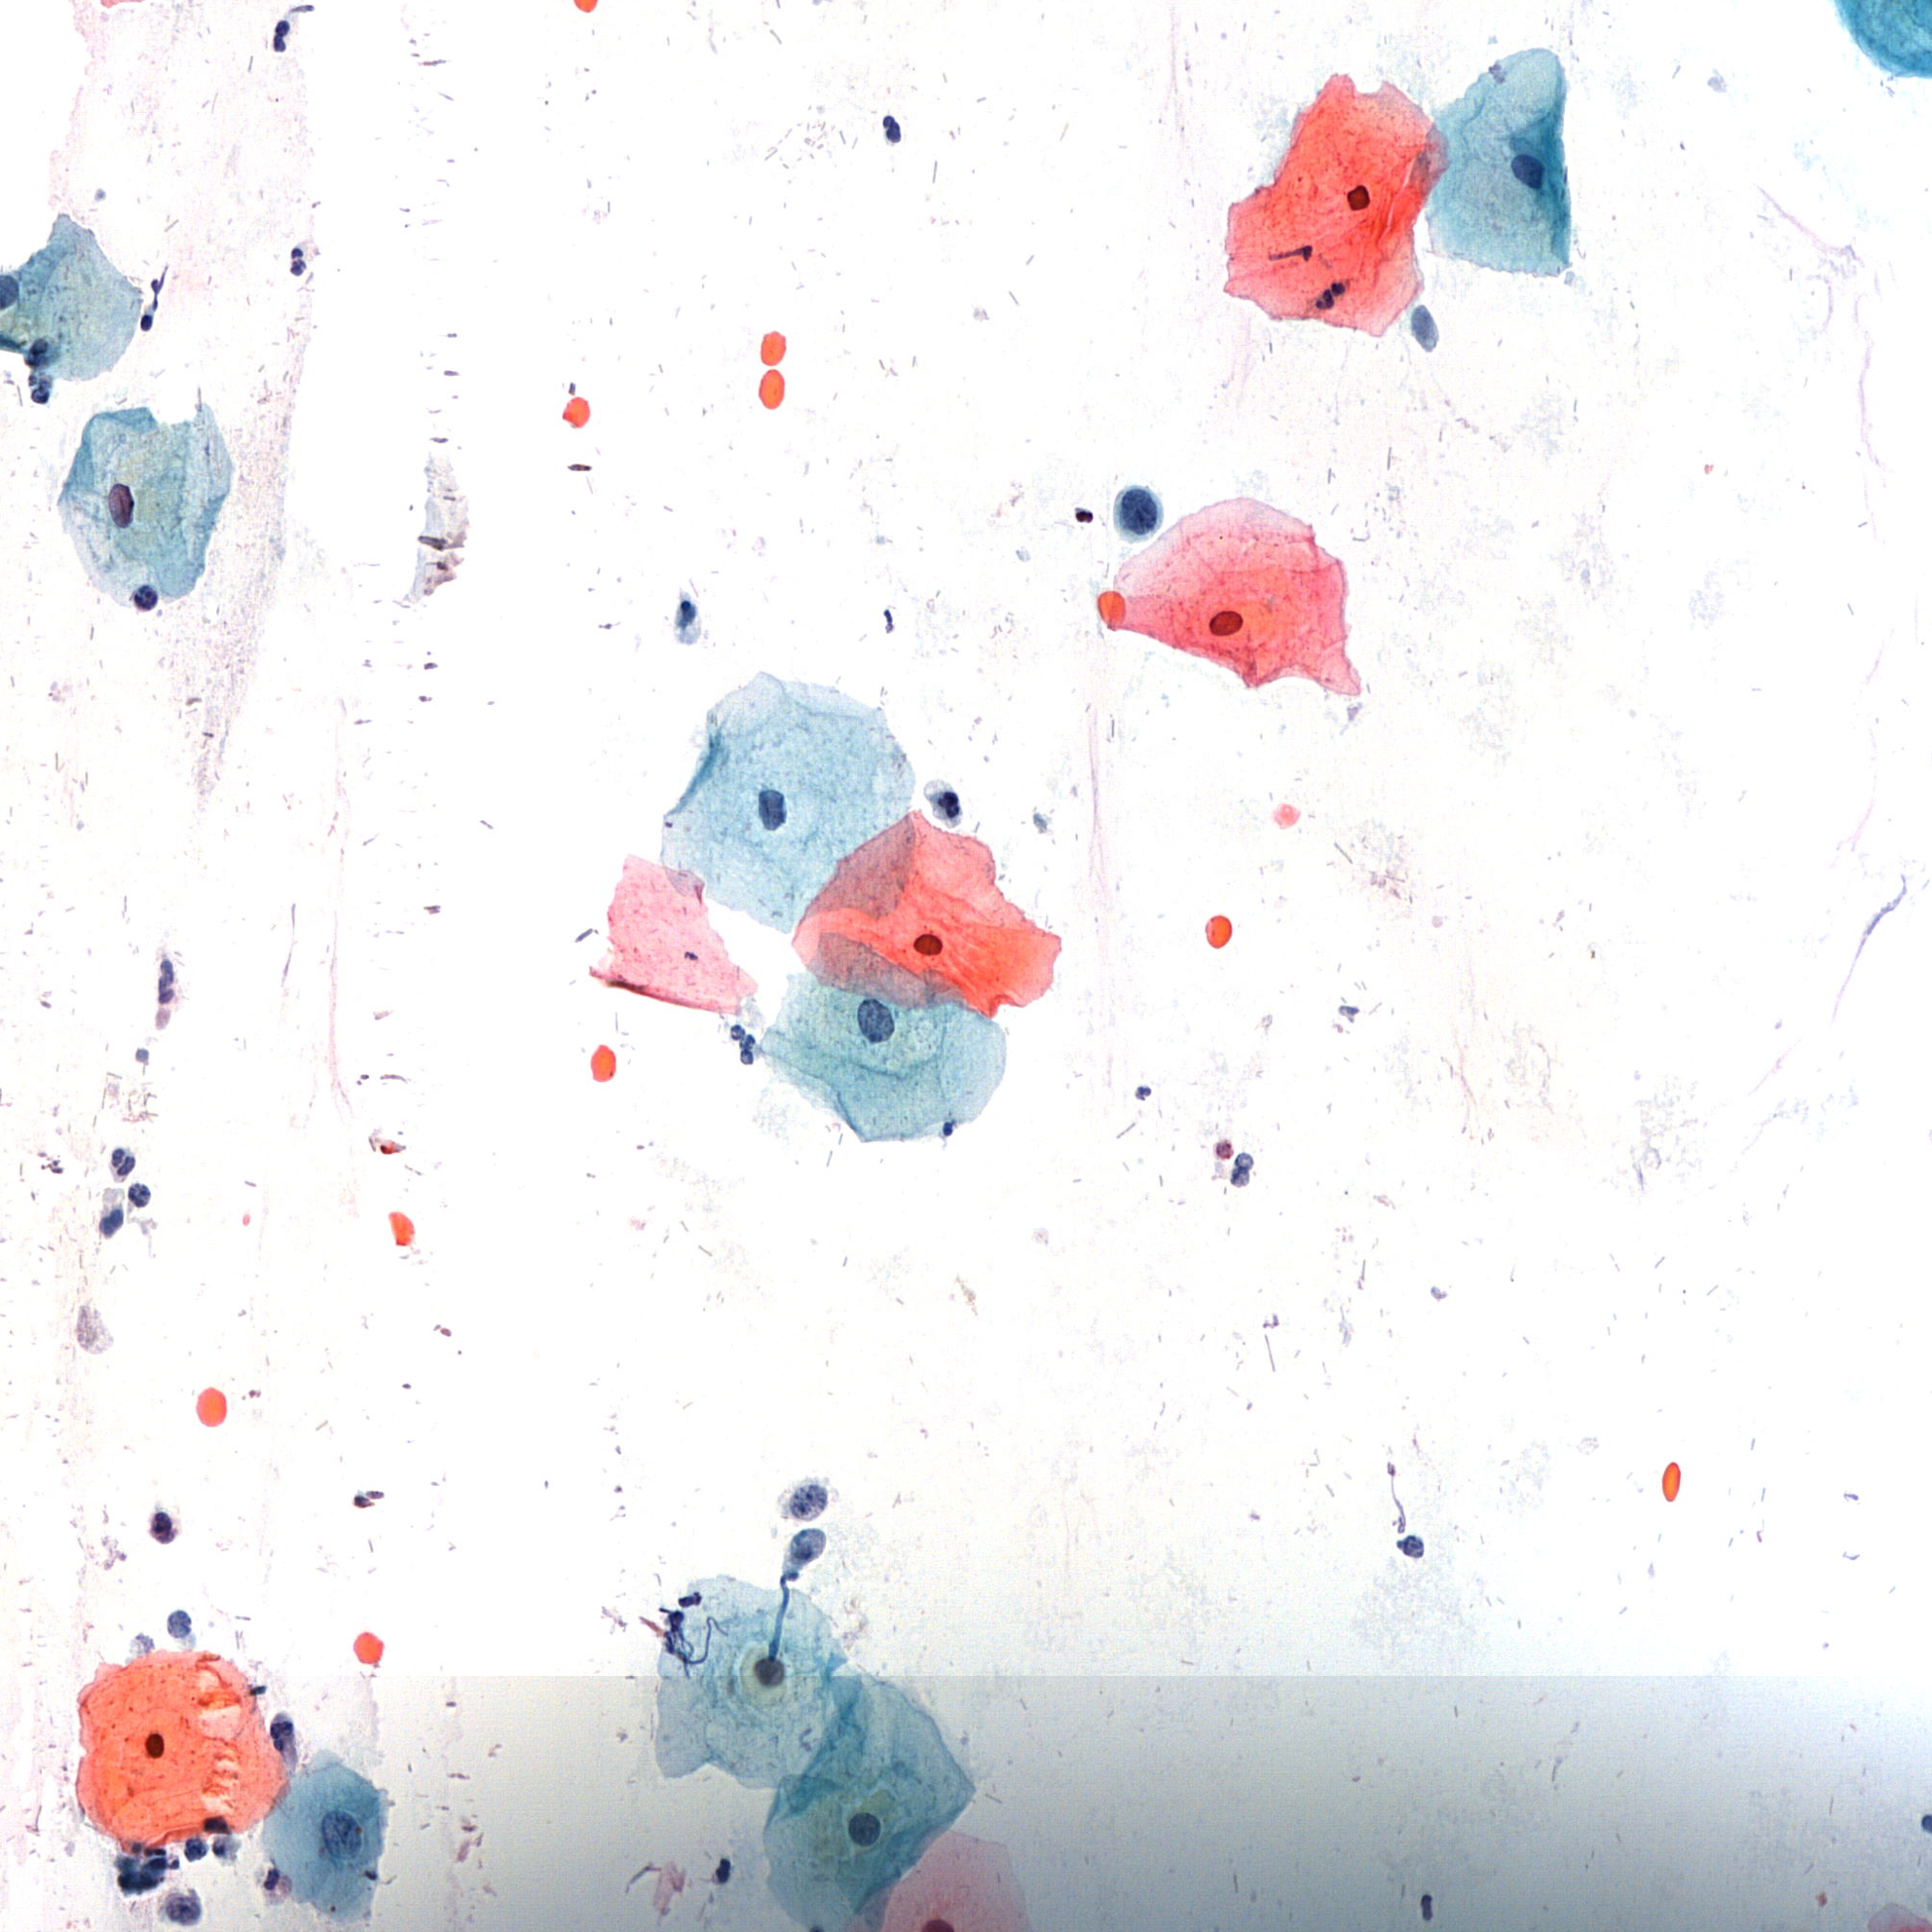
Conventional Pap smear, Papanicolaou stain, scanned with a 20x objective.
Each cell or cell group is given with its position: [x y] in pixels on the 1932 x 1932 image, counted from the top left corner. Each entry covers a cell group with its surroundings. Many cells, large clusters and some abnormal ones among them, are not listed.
1. Negative for intraepithelial lesion or malignancy (NILM): [1497 183]
2. Negative for intraepithelial lesion or malignancy (NILM): [159 506]
3. Negative for intraepithelial lesion or malignancy (NILM): [1254 588]
4. Negative for intraepithelial lesion or malignancy (NILM): [807 1712]